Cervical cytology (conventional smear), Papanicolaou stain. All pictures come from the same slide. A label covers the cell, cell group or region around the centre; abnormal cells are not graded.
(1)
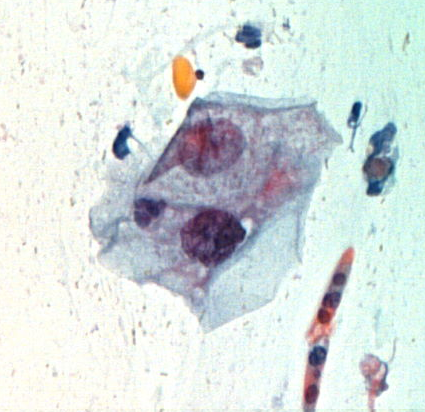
Seen here: abnormal cells (epithelial cell abnormality).
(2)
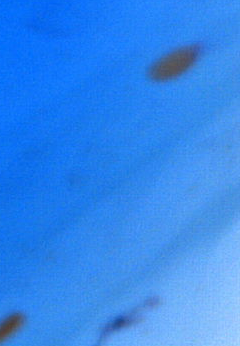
Unsuitable for assessment.
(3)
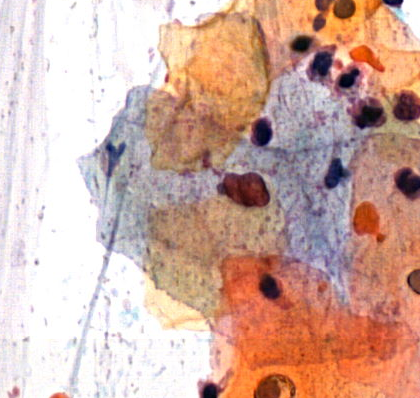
Read as normal cells (NILM).
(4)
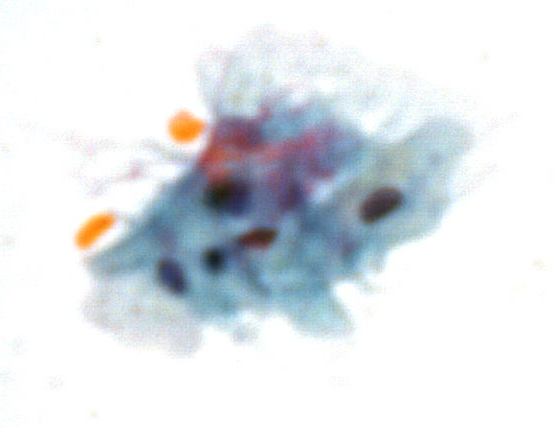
Unsuitable for assessment.
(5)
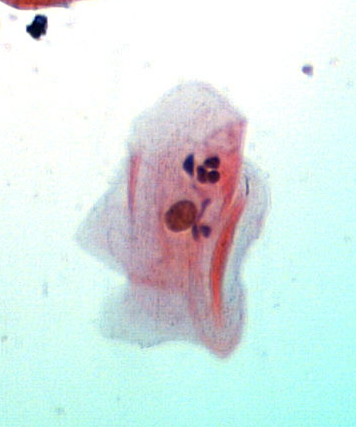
Read as normal cells (NILM).